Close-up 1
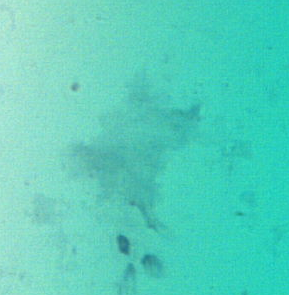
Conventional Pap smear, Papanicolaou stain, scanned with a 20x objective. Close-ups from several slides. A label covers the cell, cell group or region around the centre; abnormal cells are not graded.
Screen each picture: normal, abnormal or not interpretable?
Read as not suitable for evaluation.
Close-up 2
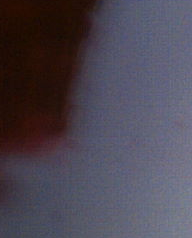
Classified as not suitable for evaluation.
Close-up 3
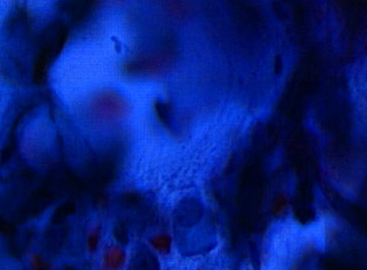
Read as not suitable for evaluation.
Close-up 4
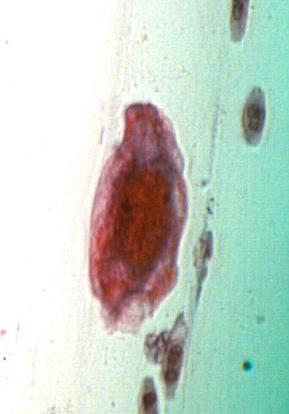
Classified as abnormal cells (epithelial cell abnormality).
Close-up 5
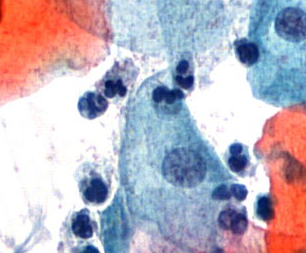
Negative for intraepithelial lesion or malignancy (NILM).
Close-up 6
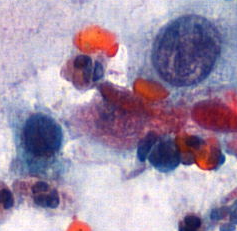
Classified as abnormal cells (epithelial cell abnormality).
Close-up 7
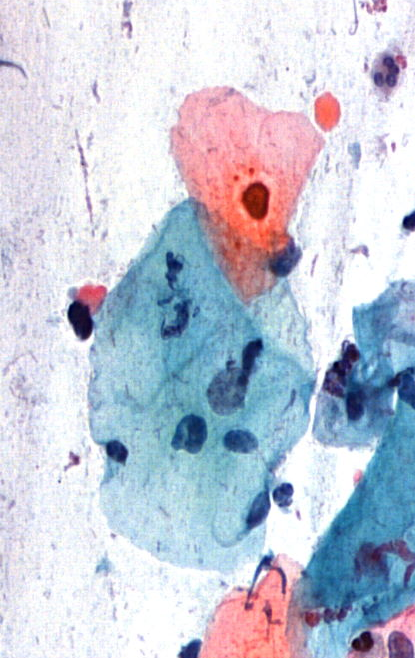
Interpretation: negative for intraepithelial lesion or malignancy (NILM).
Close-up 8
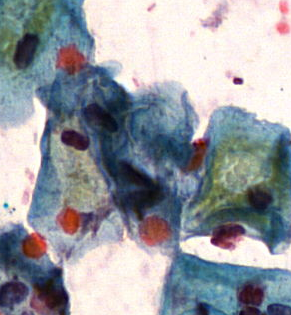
Seen here: negative for intraepithelial lesion or malignancy (NILM).